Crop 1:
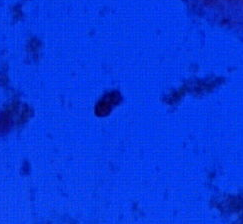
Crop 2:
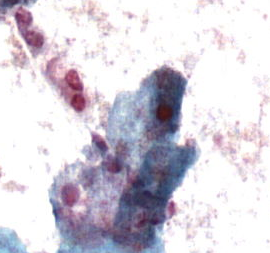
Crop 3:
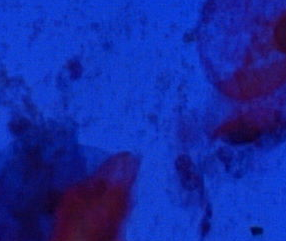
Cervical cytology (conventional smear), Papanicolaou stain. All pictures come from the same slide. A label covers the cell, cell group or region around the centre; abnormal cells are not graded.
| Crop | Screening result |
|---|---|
| 1 | not suitable for evaluation |
| 2 | not suitable for evaluation |
| 3 | not suitable for evaluation |